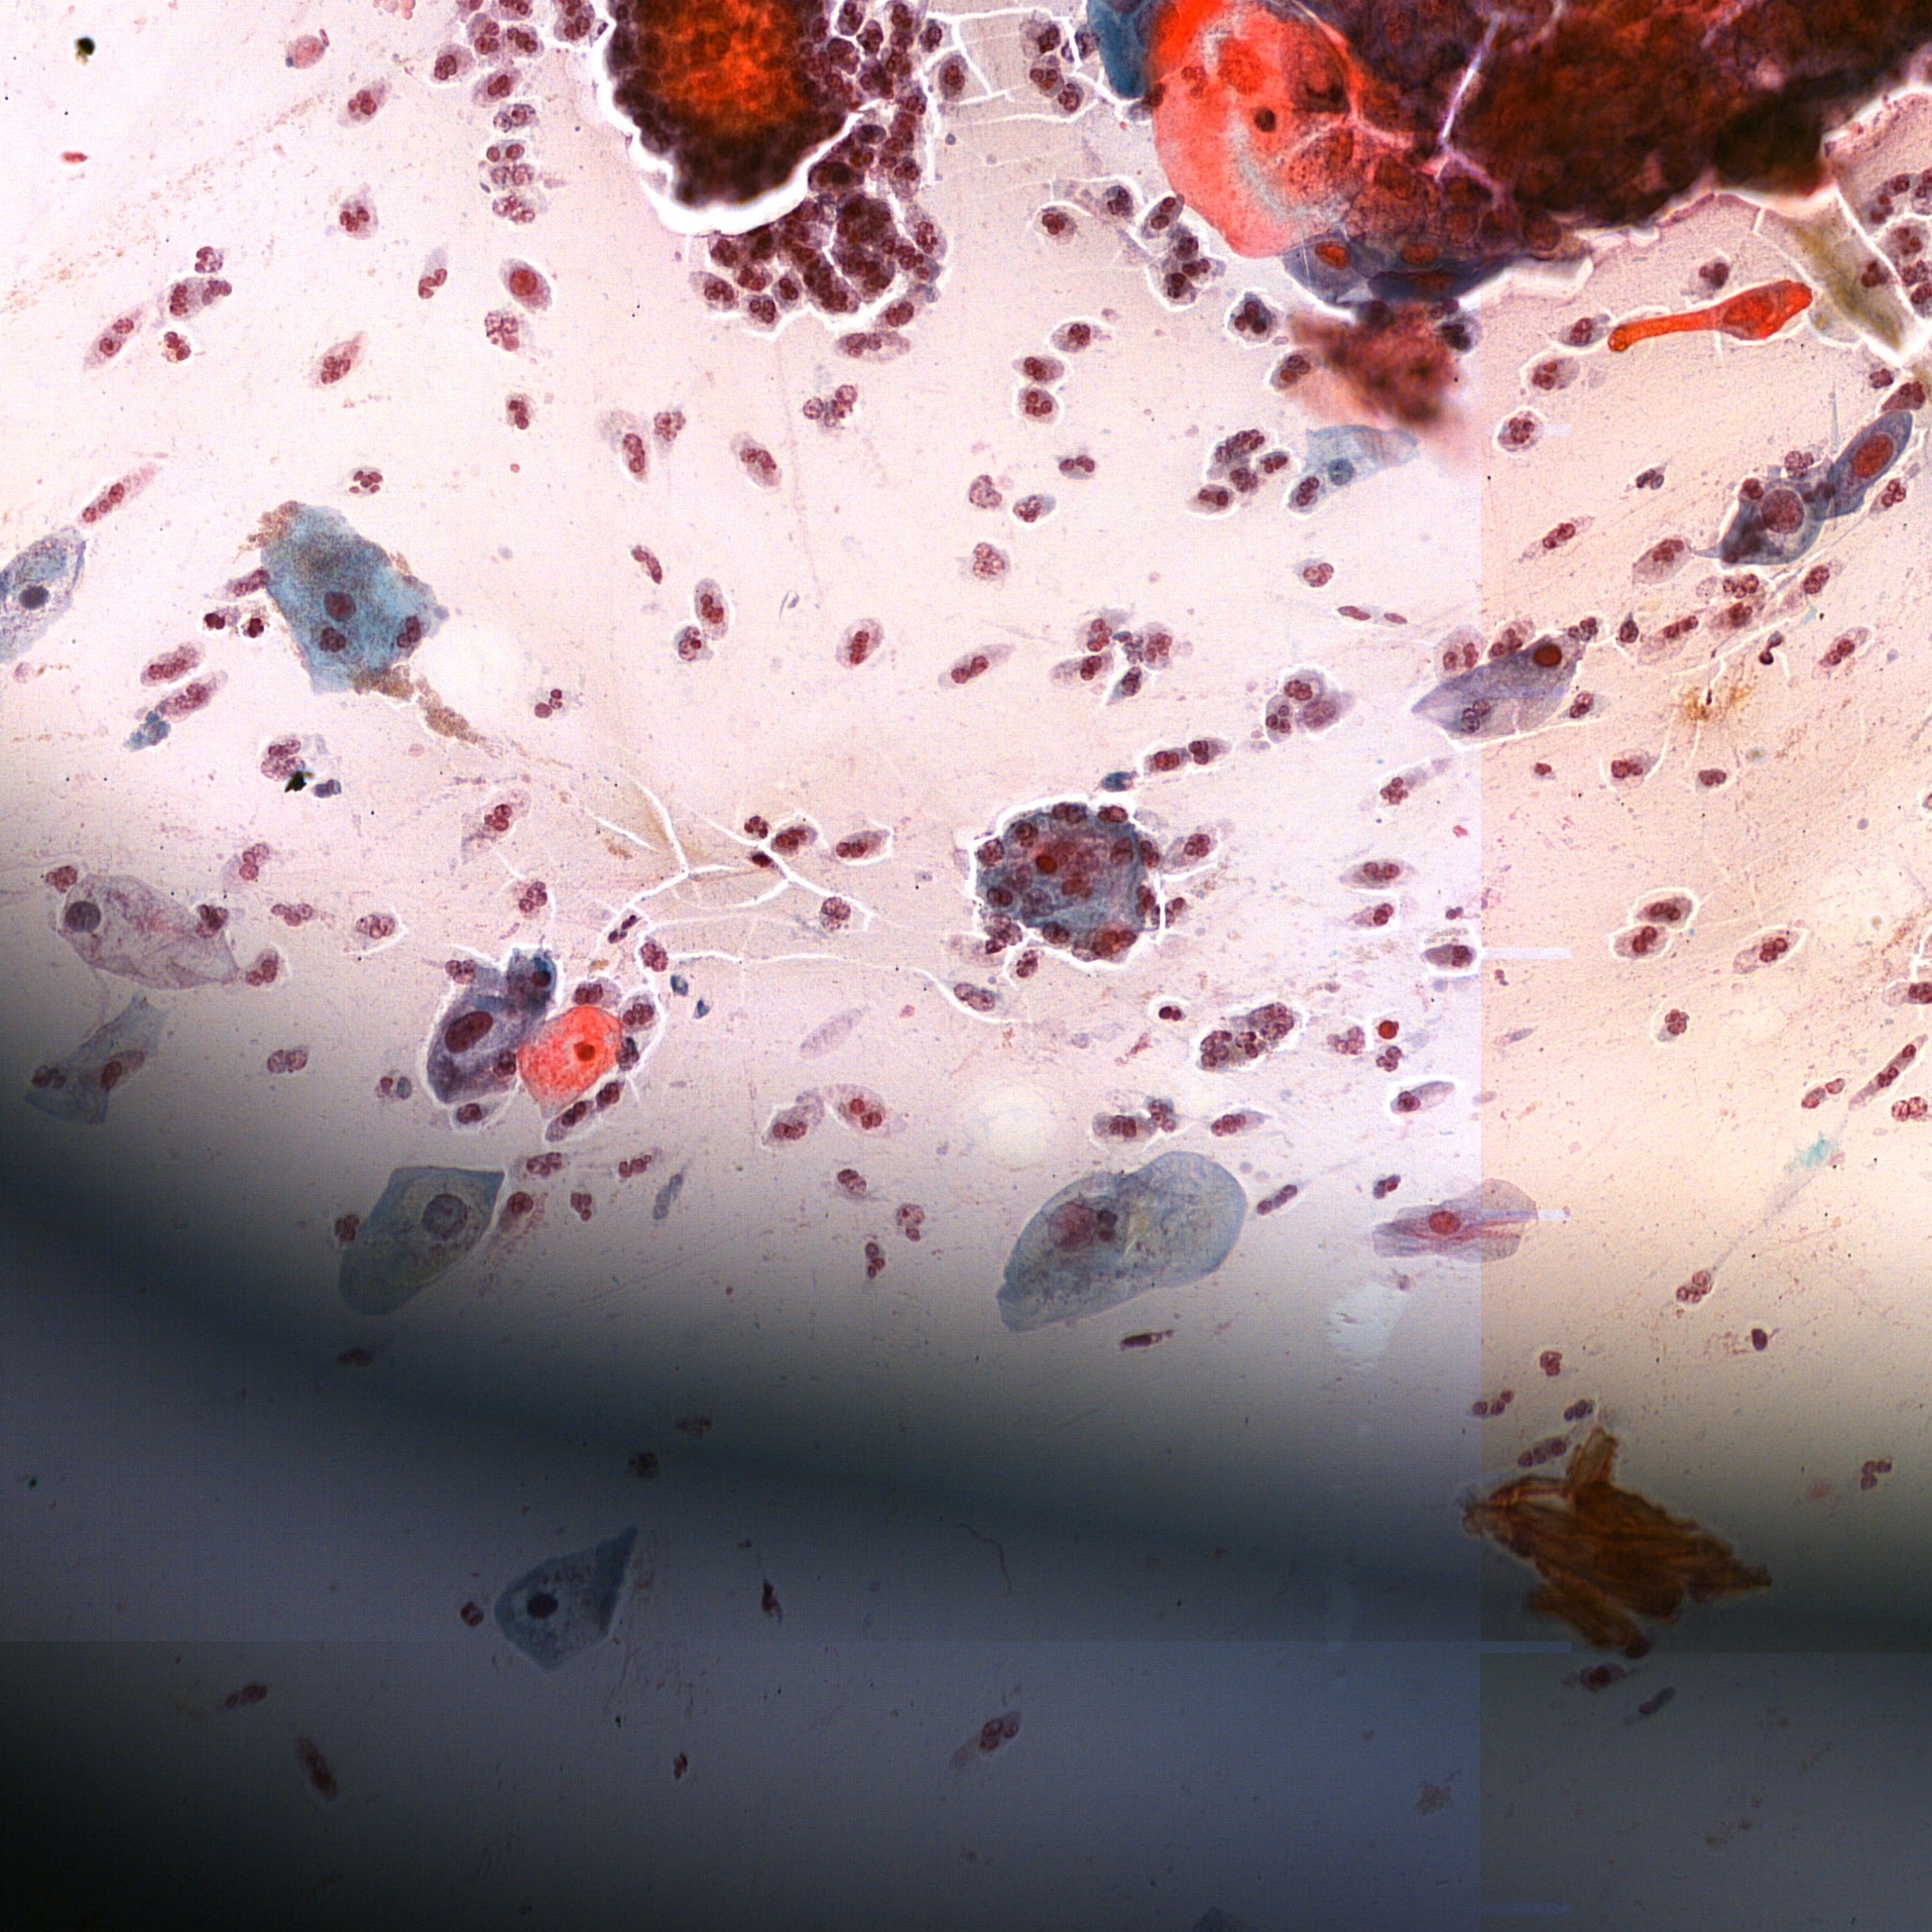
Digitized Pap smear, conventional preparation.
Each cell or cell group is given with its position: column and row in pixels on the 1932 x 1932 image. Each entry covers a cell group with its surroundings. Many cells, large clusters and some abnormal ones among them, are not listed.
Abnormal cells (epithelial cell abnormality): column 1697, row 262; column 541, row 1056
Negative for intraepithelial lesion or malignancy (NILM): column 347, row 613; column 1075, row 876; column 619, row 1043